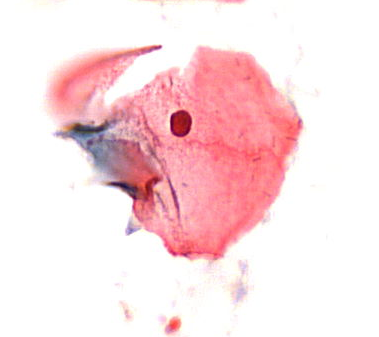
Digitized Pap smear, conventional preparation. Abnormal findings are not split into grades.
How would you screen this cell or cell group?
Read as negative for intraepithelial lesion or malignancy (NILM).